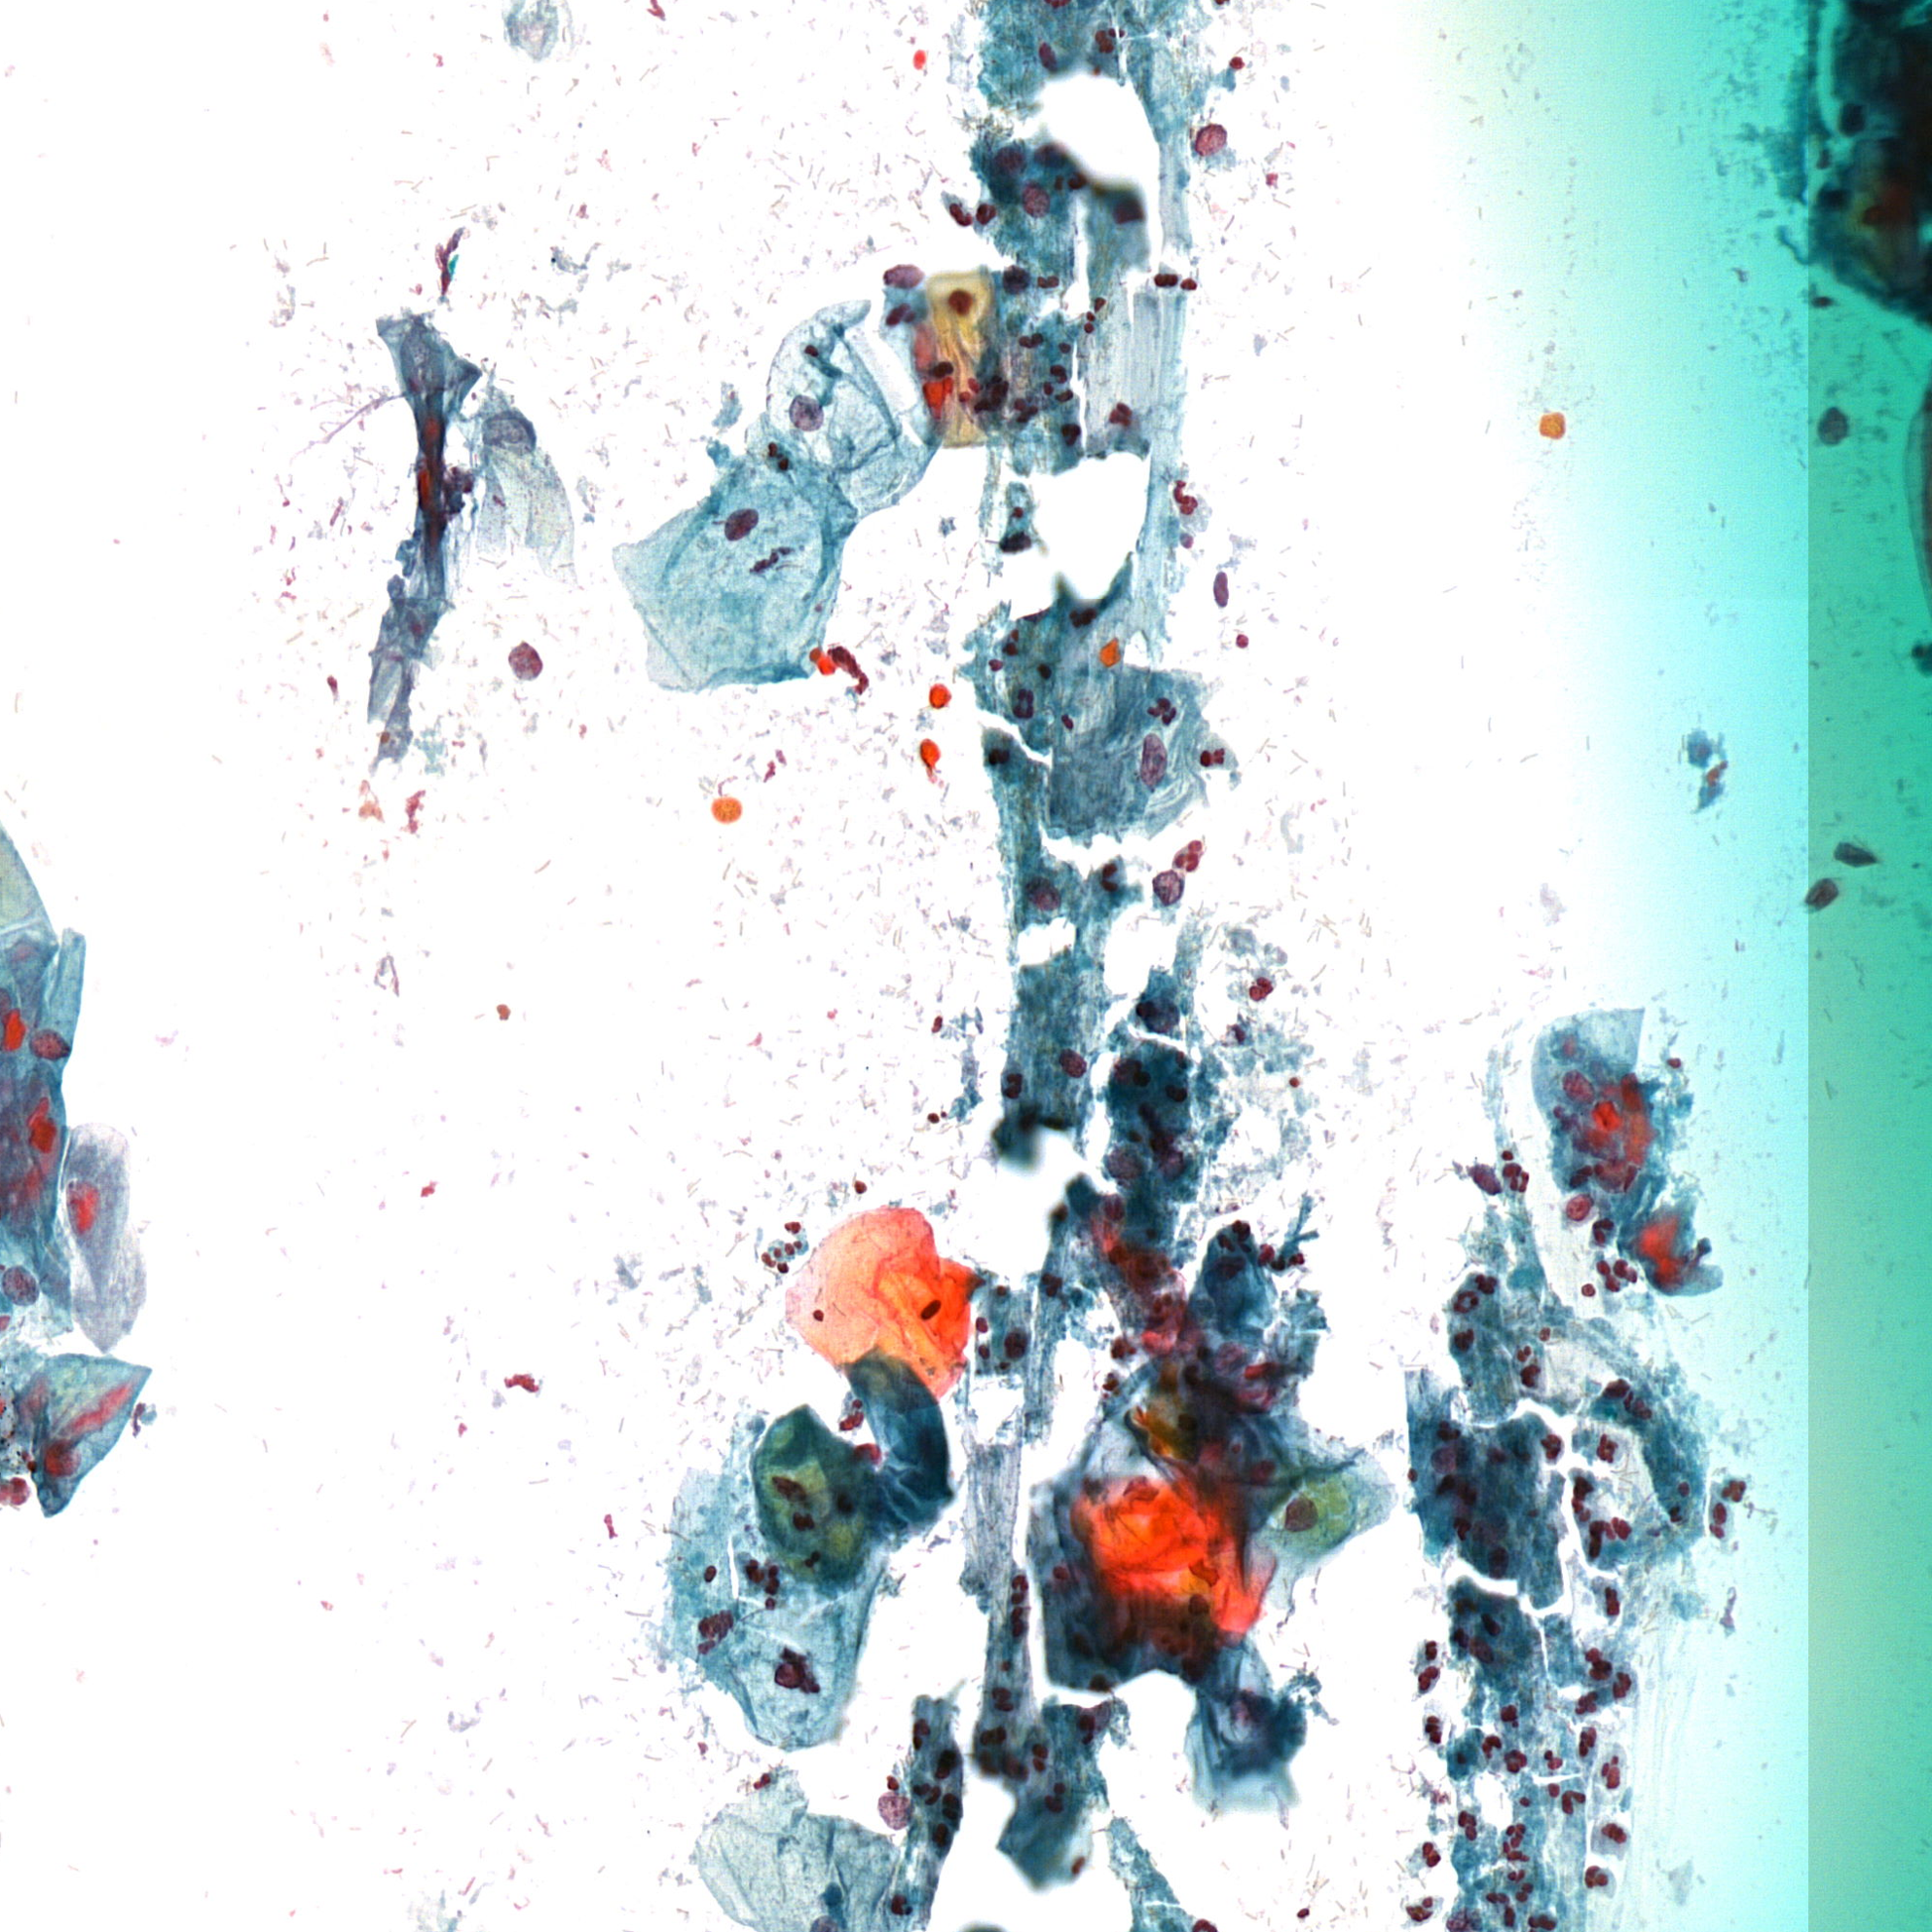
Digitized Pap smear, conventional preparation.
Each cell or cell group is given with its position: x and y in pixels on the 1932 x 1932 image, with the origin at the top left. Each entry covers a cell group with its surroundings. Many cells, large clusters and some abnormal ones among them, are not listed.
1. Normal, NILM: x=748, y=567